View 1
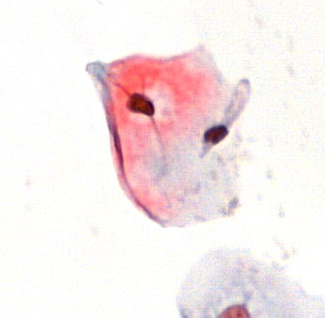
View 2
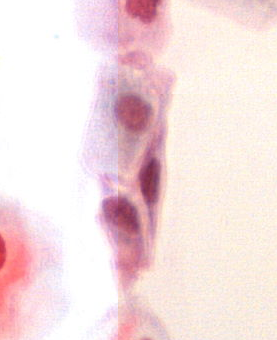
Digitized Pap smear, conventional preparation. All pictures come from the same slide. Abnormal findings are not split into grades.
View 1: negative for intraepithelial lesion or malignancy (NILM)
View 2: negative for intraepithelial lesion or malignancy (NILM)